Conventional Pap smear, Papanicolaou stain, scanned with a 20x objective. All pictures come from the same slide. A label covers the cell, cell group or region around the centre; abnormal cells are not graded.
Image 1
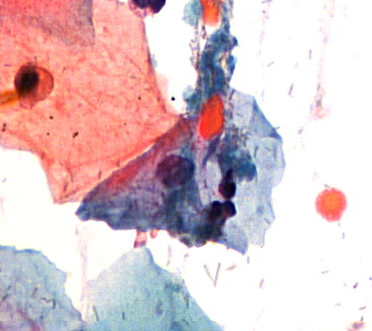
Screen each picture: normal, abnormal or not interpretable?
Classified as normal, NILM.
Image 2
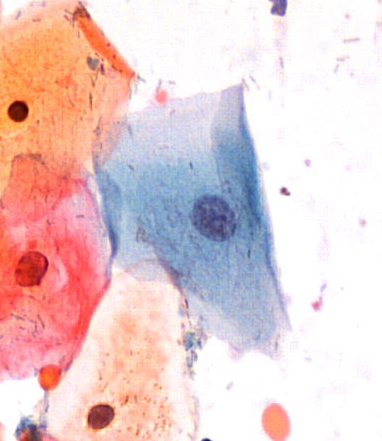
Seen here: normal, NILM.
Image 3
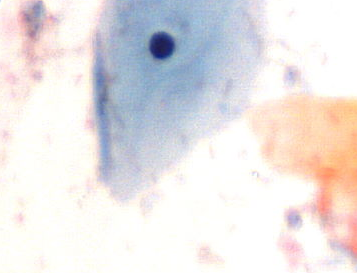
Seen here: unsuitable for assessment.
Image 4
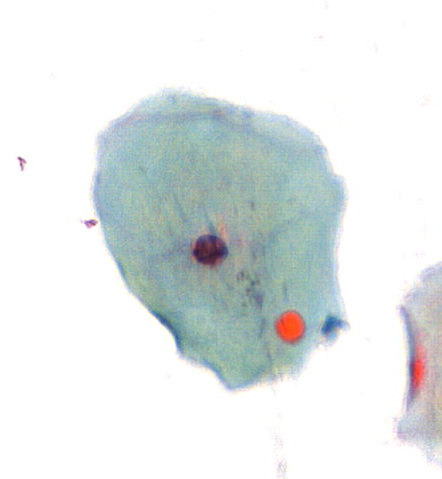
Interpretation: normal, NILM.
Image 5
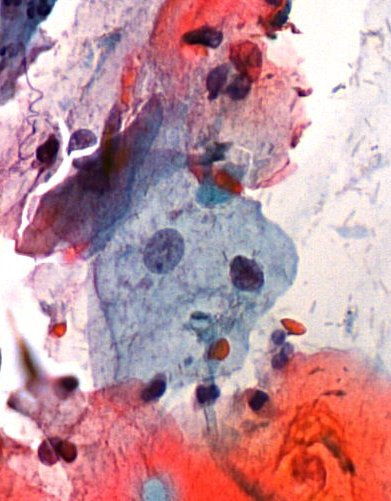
Interpretation: normal, NILM.
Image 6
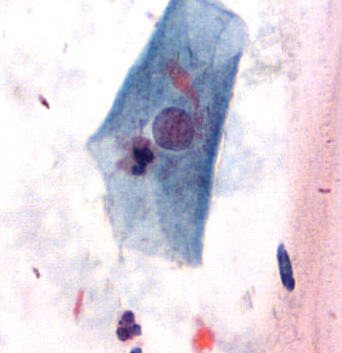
Normal, NILM.
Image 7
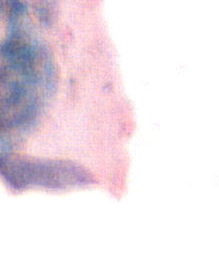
Seen here: unsuitable for assessment.
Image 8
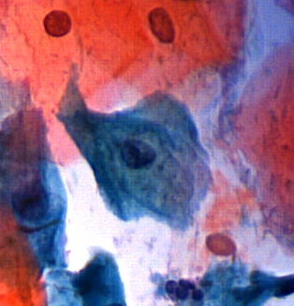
Normal, NILM.